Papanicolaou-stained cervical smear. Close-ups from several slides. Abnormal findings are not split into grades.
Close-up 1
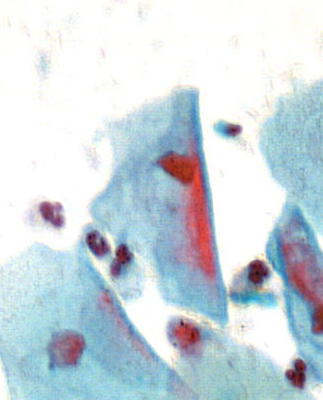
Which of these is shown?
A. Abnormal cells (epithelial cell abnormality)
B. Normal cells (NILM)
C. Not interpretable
B. Normal cells (NILM)
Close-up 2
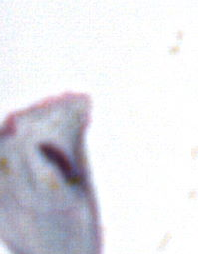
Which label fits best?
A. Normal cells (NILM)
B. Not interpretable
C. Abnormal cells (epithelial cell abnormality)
B. Not interpretable